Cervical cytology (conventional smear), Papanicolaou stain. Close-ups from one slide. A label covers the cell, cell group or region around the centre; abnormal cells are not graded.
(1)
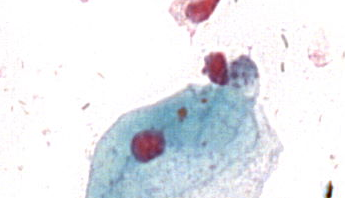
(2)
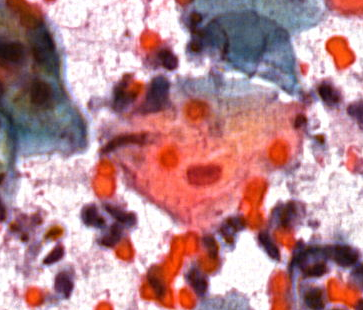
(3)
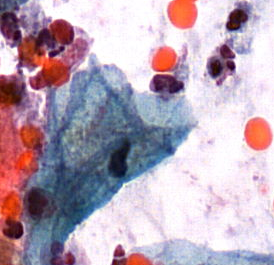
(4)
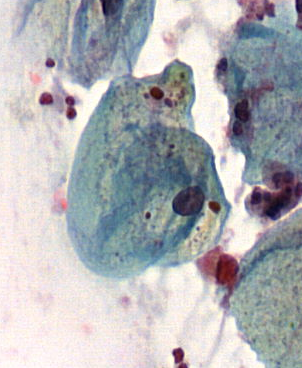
{"image_1": "normal cells (NILM)", "image_2": "normal cells (NILM)", "image_3": "normal cells (NILM)", "image_4": "normal cells (NILM)"}